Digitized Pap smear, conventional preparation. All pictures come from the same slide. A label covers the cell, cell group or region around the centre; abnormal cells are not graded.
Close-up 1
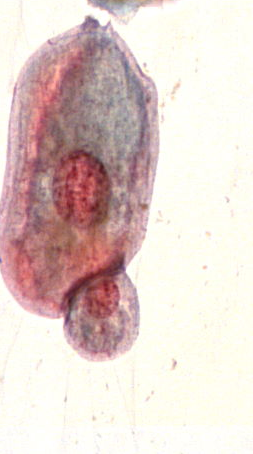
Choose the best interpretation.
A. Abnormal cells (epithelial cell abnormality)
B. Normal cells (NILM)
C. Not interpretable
A. Abnormal cells (epithelial cell abnormality)
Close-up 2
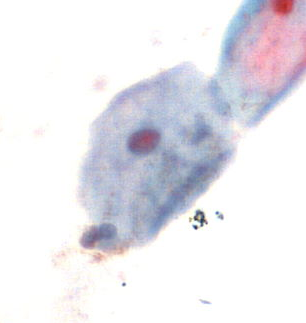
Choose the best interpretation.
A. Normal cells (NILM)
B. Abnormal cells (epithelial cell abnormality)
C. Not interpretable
A. Normal cells (NILM)
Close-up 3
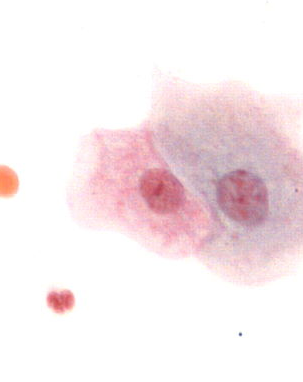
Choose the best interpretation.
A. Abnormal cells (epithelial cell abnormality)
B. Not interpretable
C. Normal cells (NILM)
A. Abnormal cells (epithelial cell abnormality)